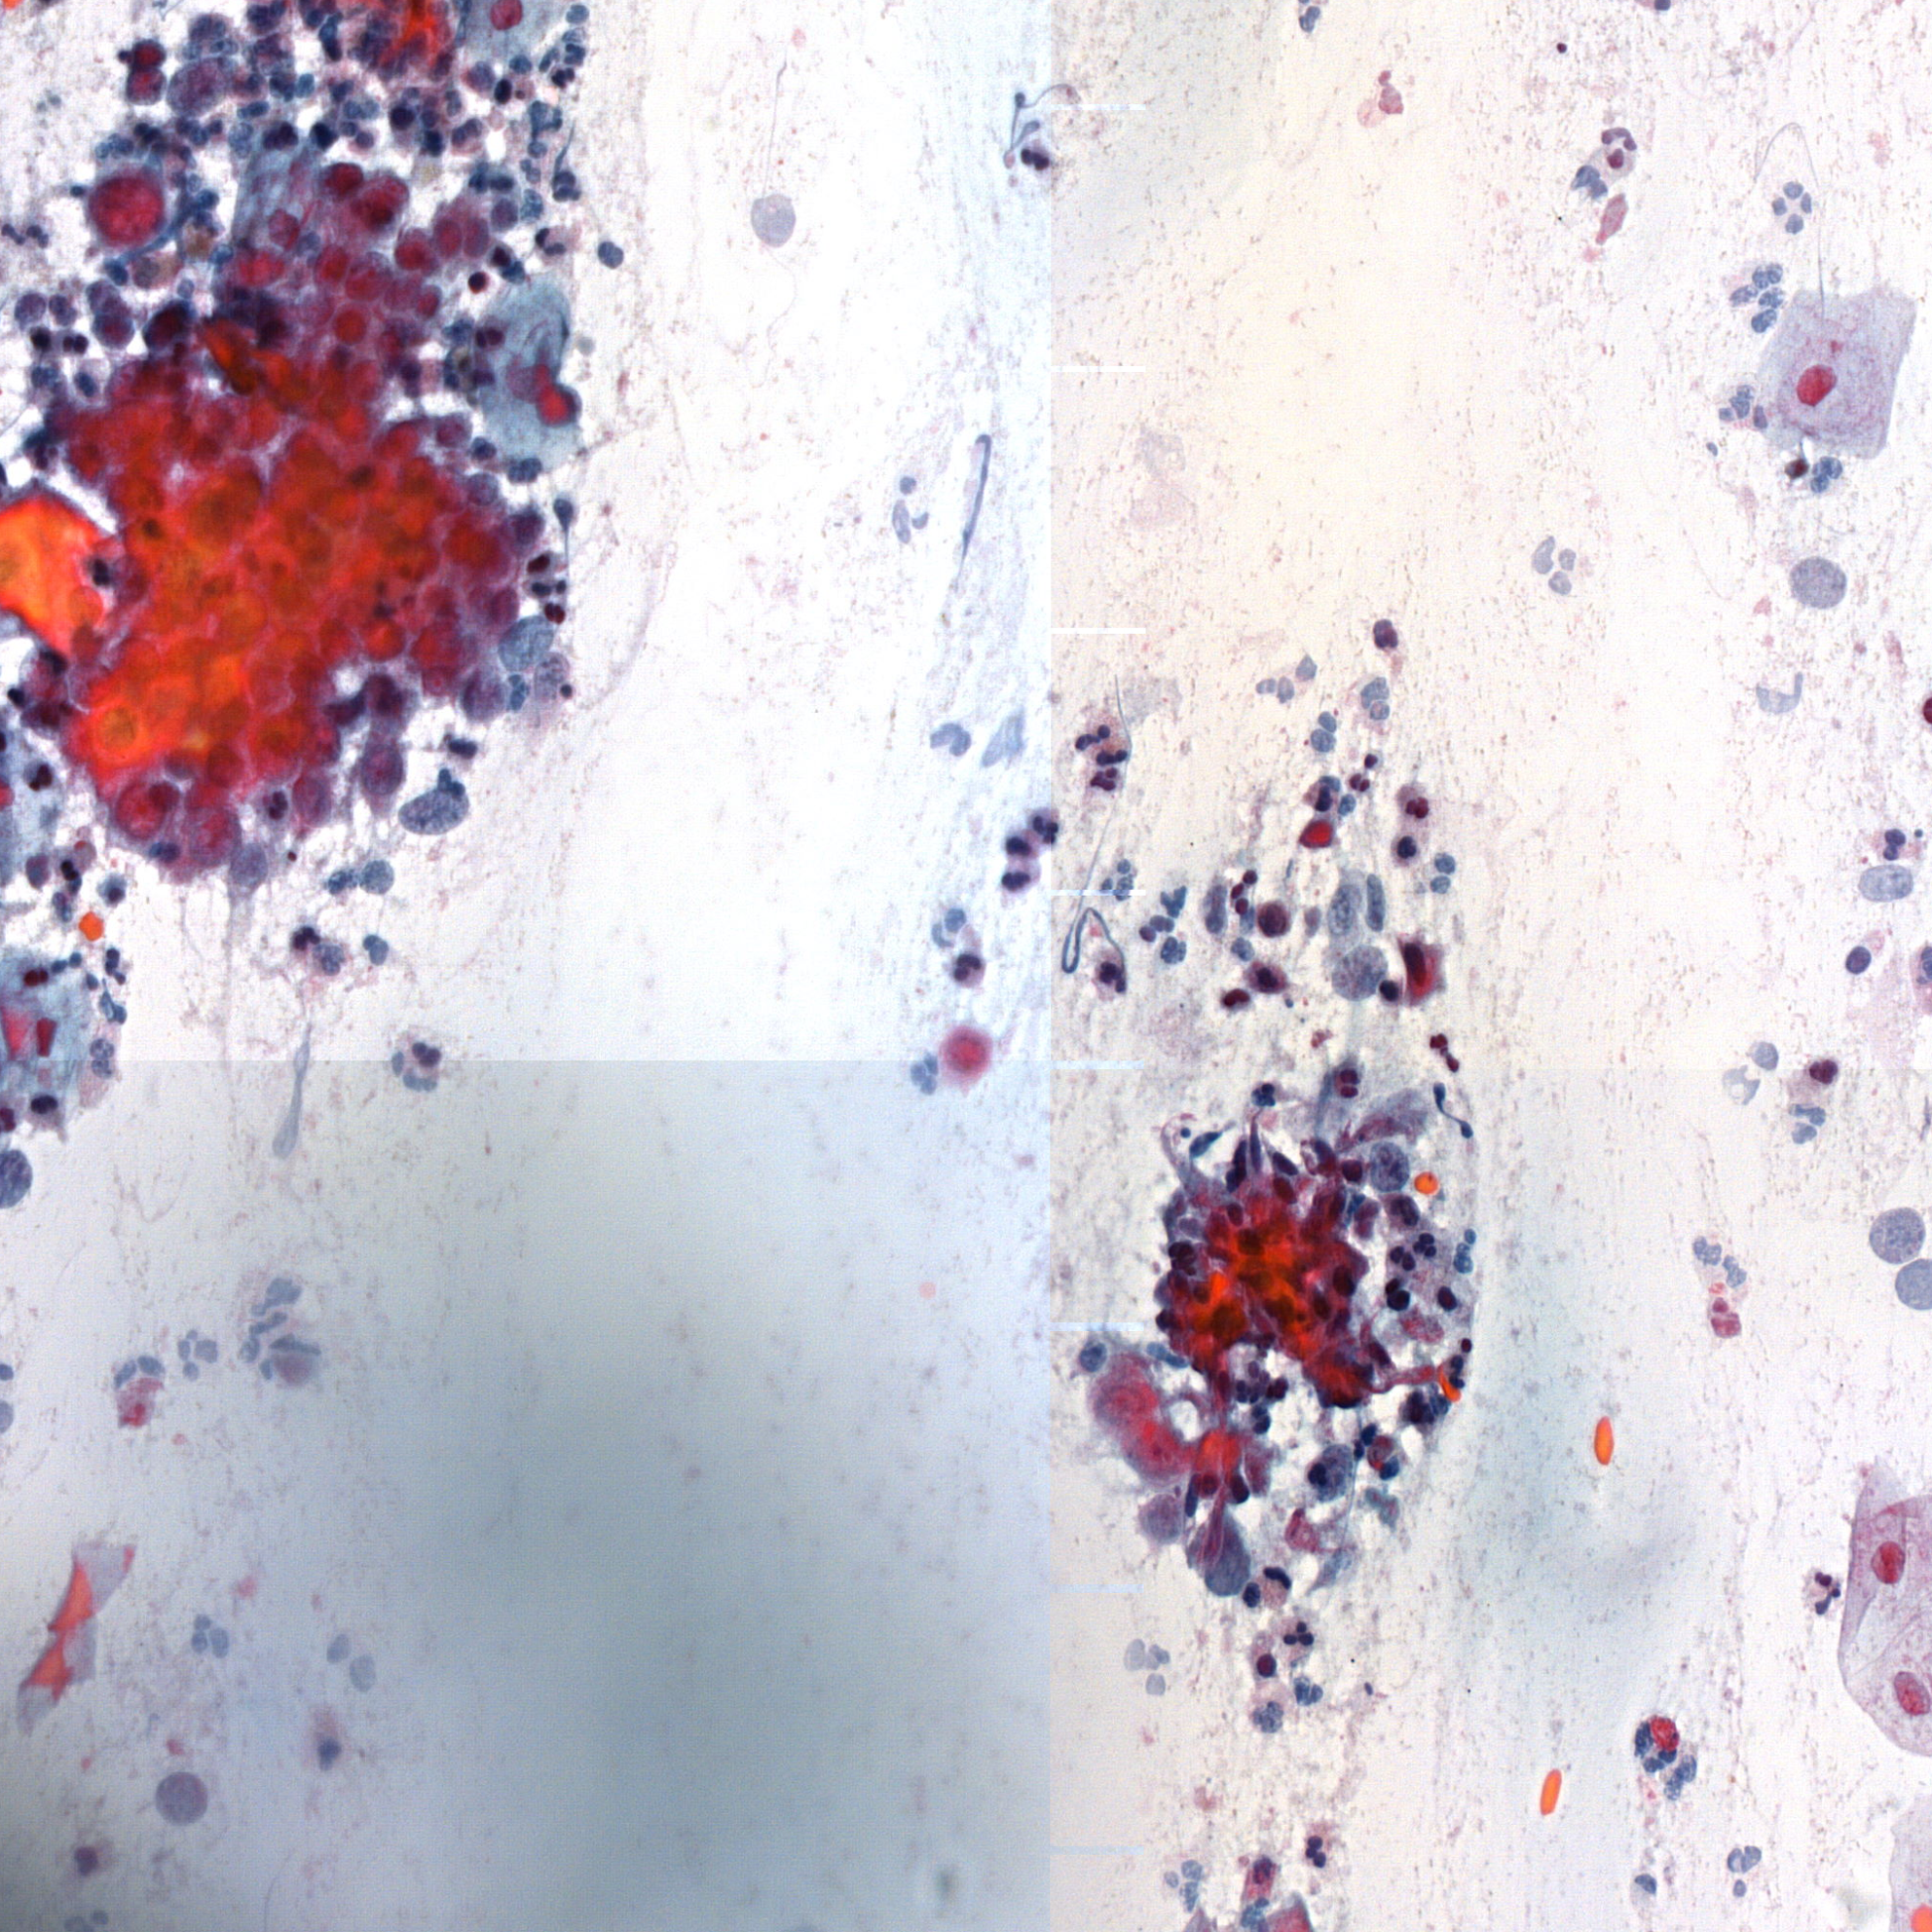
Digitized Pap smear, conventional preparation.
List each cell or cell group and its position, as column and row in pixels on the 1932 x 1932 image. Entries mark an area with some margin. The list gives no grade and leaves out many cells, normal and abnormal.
Abnormal epithelial cells: column 296, row 173; column 1263, row 1281
Normal cells (NILM): column 46, row 1030; column 1897, row 1697
Unsuitable for assessment: column 1920, row 1914